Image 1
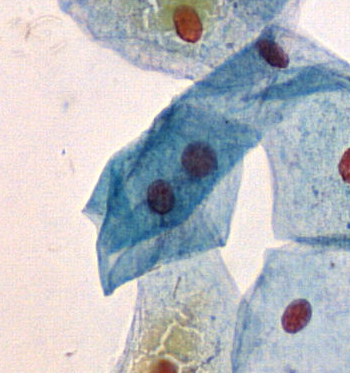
Digitized Pap smear, conventional preparation.
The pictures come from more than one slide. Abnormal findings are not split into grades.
{"screening_result": "normal cells (NILM)"}
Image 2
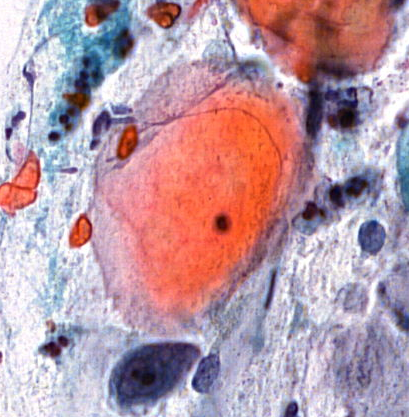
{"screening_result": "normal cells (NILM)"}